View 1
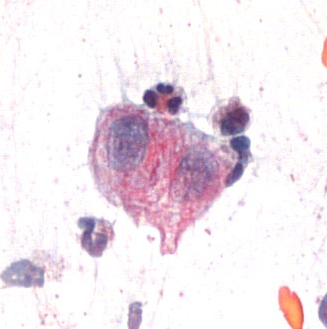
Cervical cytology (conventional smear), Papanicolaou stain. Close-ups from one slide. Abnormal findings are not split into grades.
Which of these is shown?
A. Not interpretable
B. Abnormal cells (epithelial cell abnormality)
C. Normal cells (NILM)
B. Abnormal cells (epithelial cell abnormality)
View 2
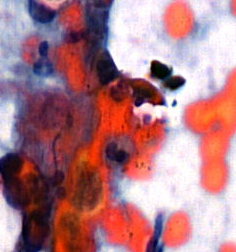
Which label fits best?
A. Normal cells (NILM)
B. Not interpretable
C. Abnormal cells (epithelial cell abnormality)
C. Abnormal cells (epithelial cell abnormality)